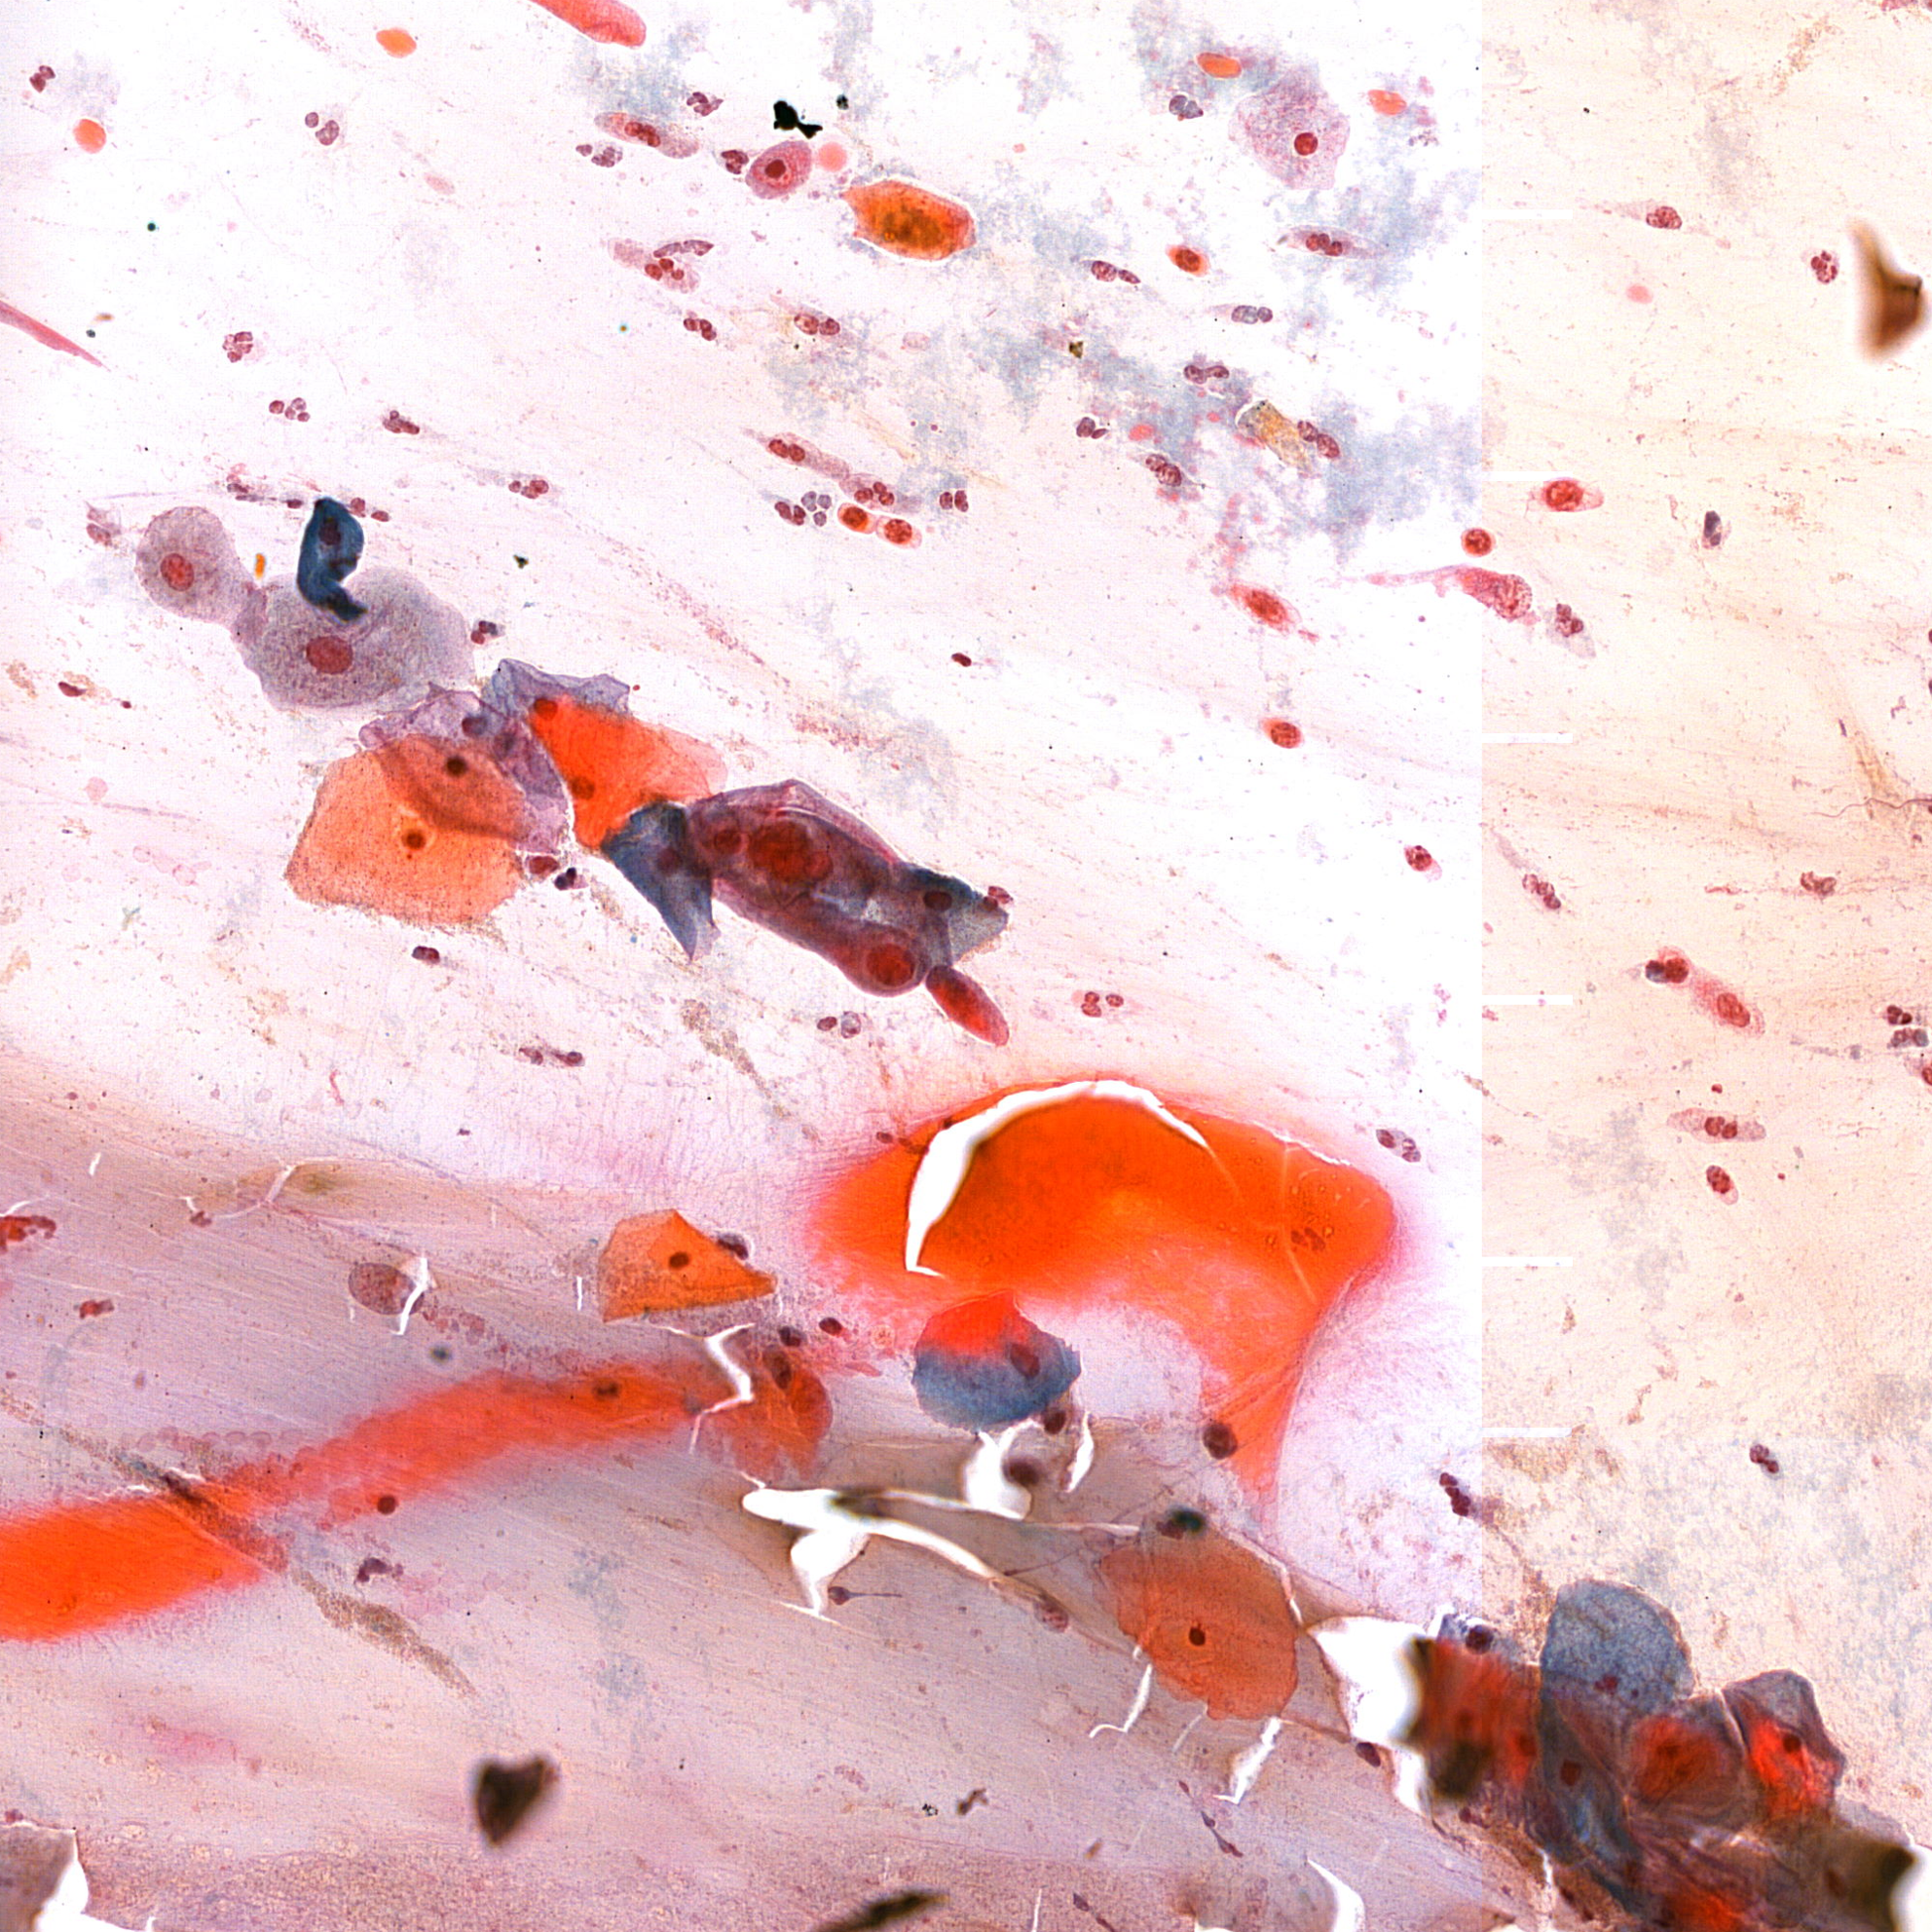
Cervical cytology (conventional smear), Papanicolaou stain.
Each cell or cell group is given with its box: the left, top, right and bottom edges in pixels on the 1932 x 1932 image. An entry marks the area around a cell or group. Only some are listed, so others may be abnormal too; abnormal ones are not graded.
Abnormal epithelial cells: left=623, top=717, right=1073, bottom=1094; left=732, top=928, right=1017, bottom=1176